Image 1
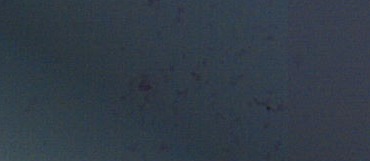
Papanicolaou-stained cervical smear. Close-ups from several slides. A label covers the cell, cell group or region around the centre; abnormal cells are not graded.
{"screening_result": "not interpretable"}
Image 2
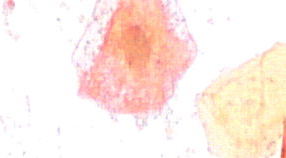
{"screening_result": "not interpretable"}
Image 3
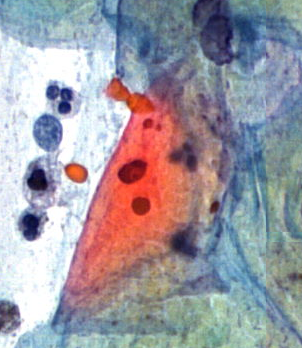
{"screening_result": "normal cells (NILM)"}
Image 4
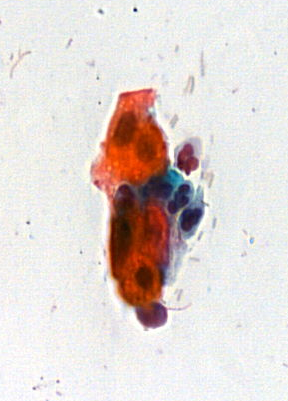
{"screening_result": "normal cells (NILM)"}
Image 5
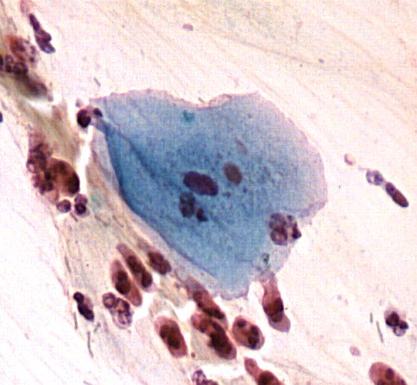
{"screening_result": "normal cells (NILM)"}